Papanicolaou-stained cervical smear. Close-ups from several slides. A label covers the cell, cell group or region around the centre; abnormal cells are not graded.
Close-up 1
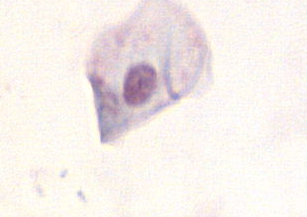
Screening result: negative for intraepithelial lesion or malignancy (NILM)
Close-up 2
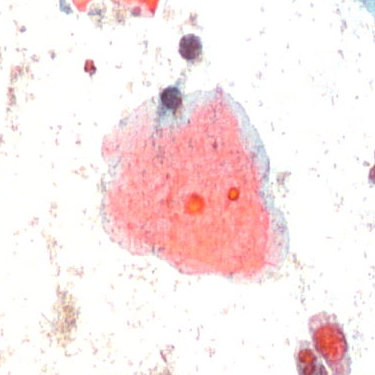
Screening result: negative for intraepithelial lesion or malignancy (NILM)